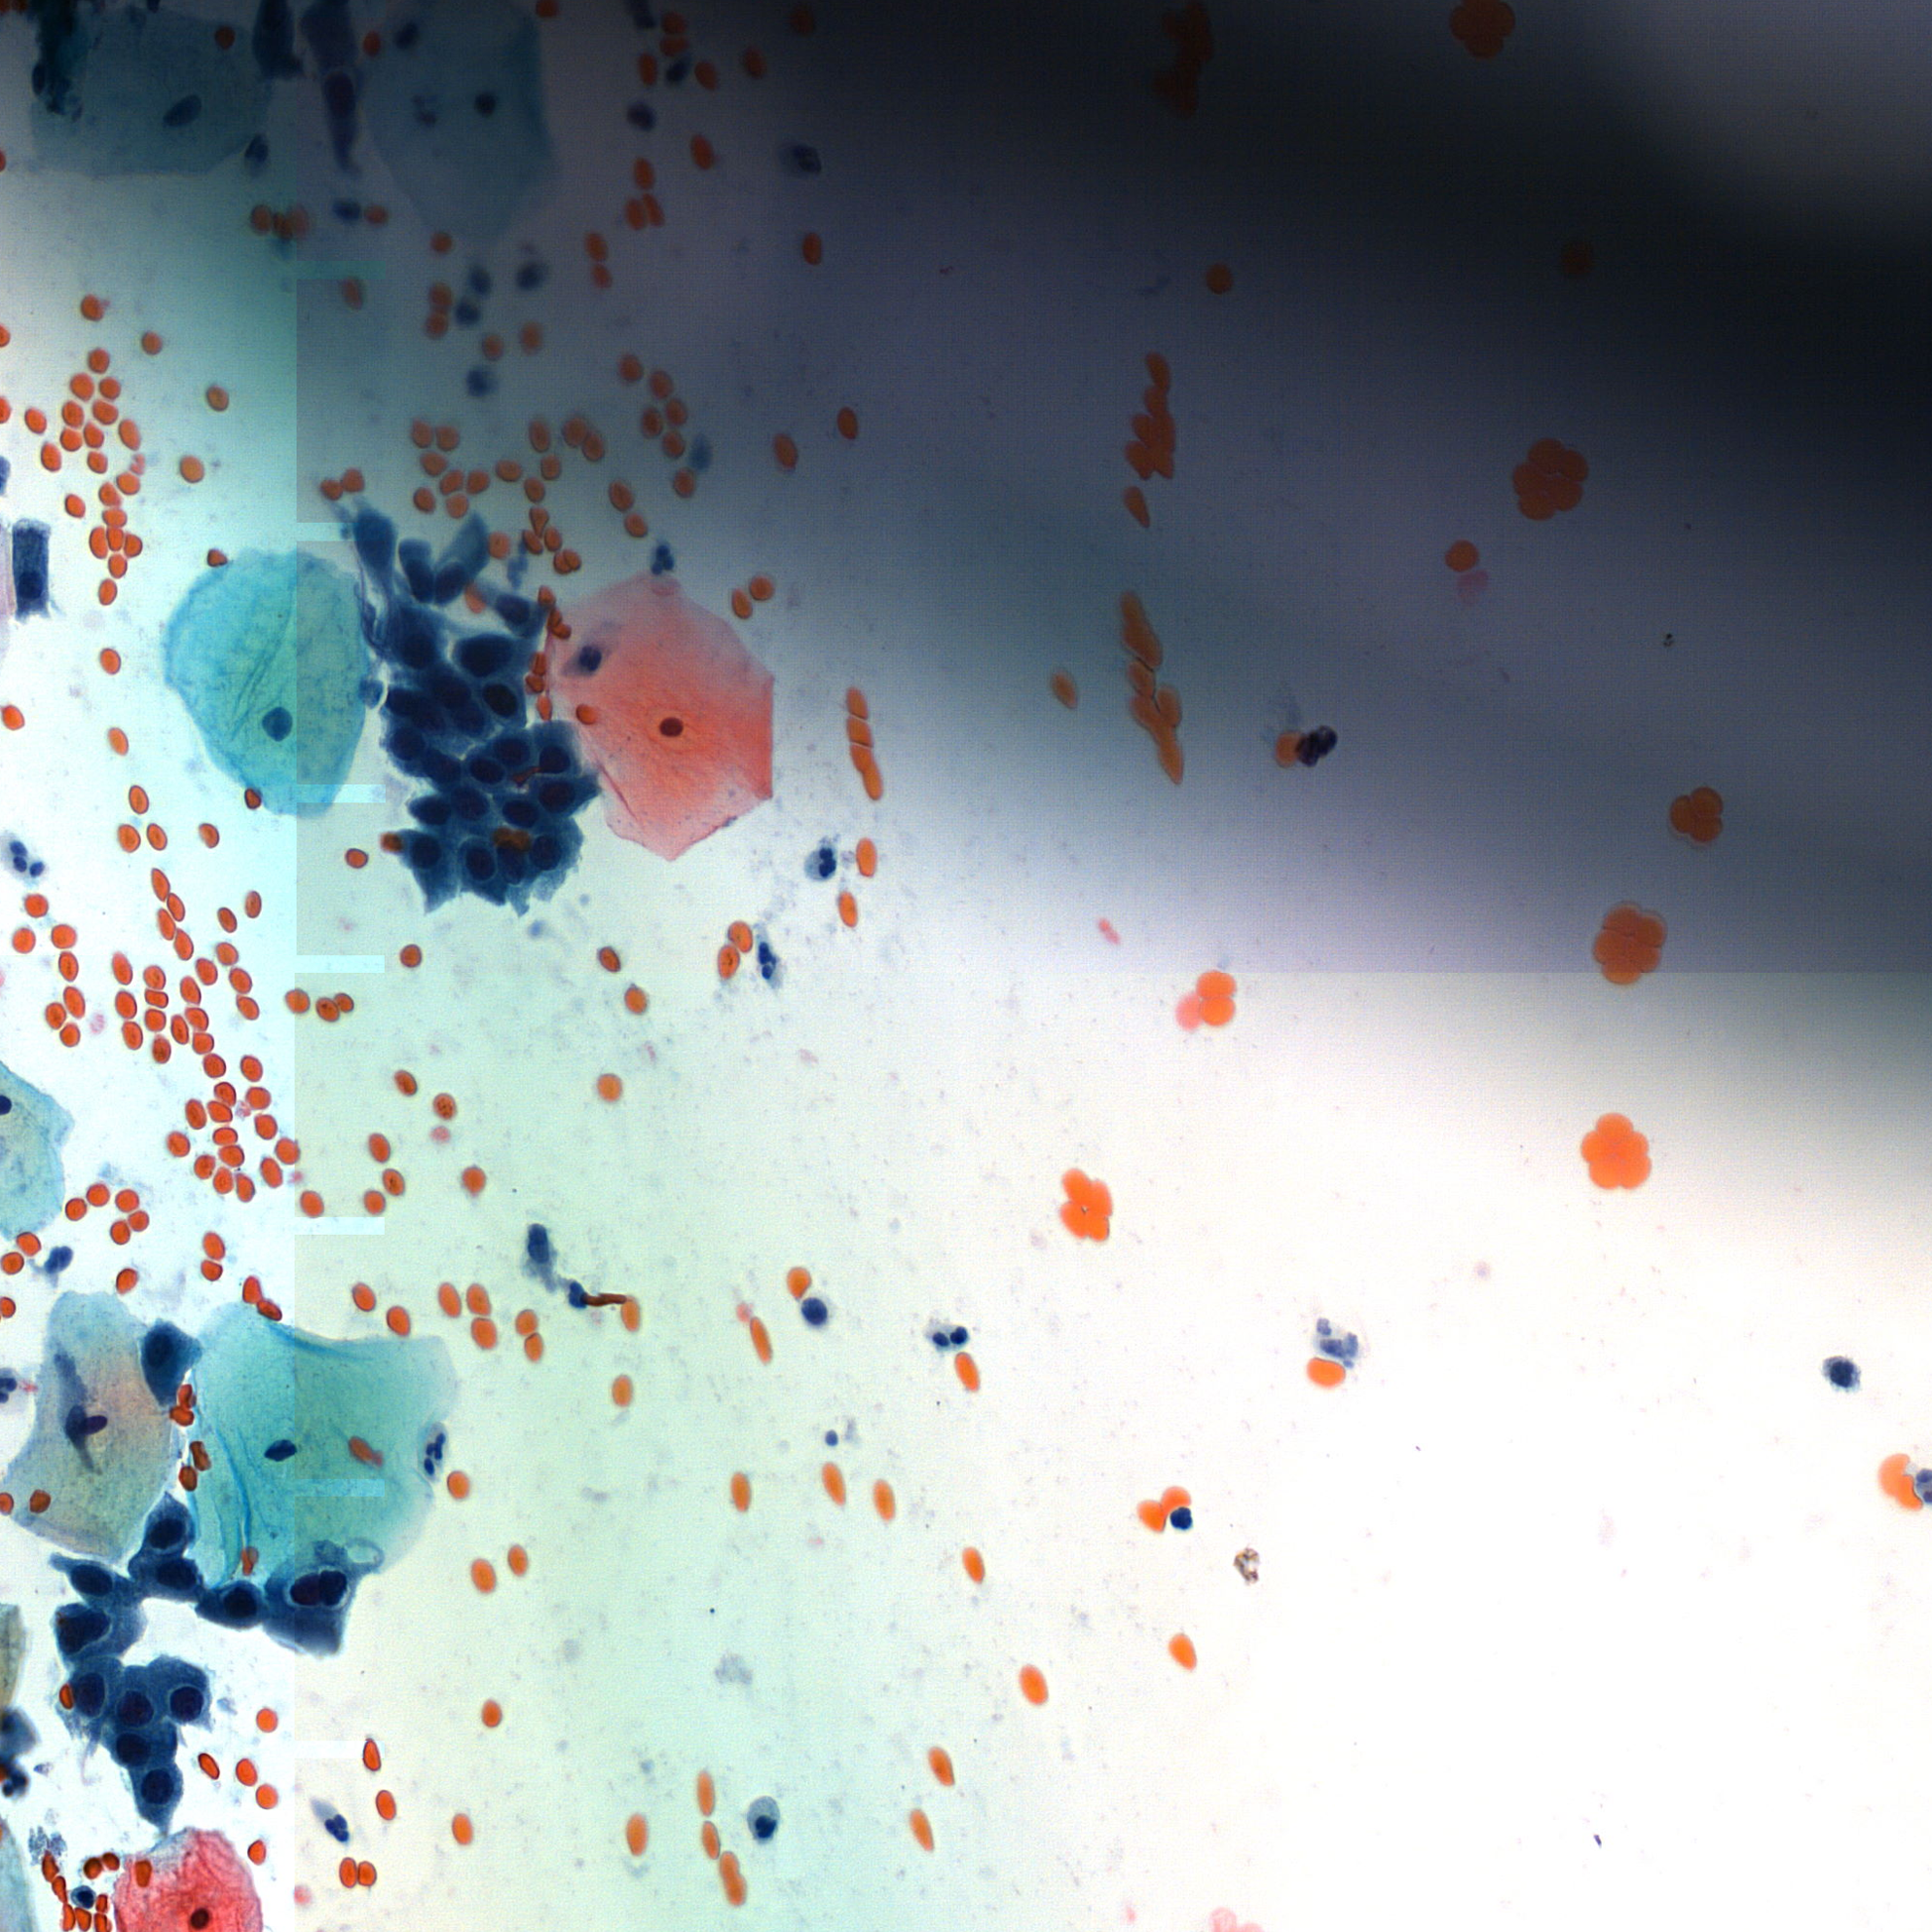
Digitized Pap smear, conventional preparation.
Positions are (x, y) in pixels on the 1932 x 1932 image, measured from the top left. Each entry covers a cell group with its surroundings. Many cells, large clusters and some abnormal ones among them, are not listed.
1. No epithelial abnormality (NILM): (713, 733)